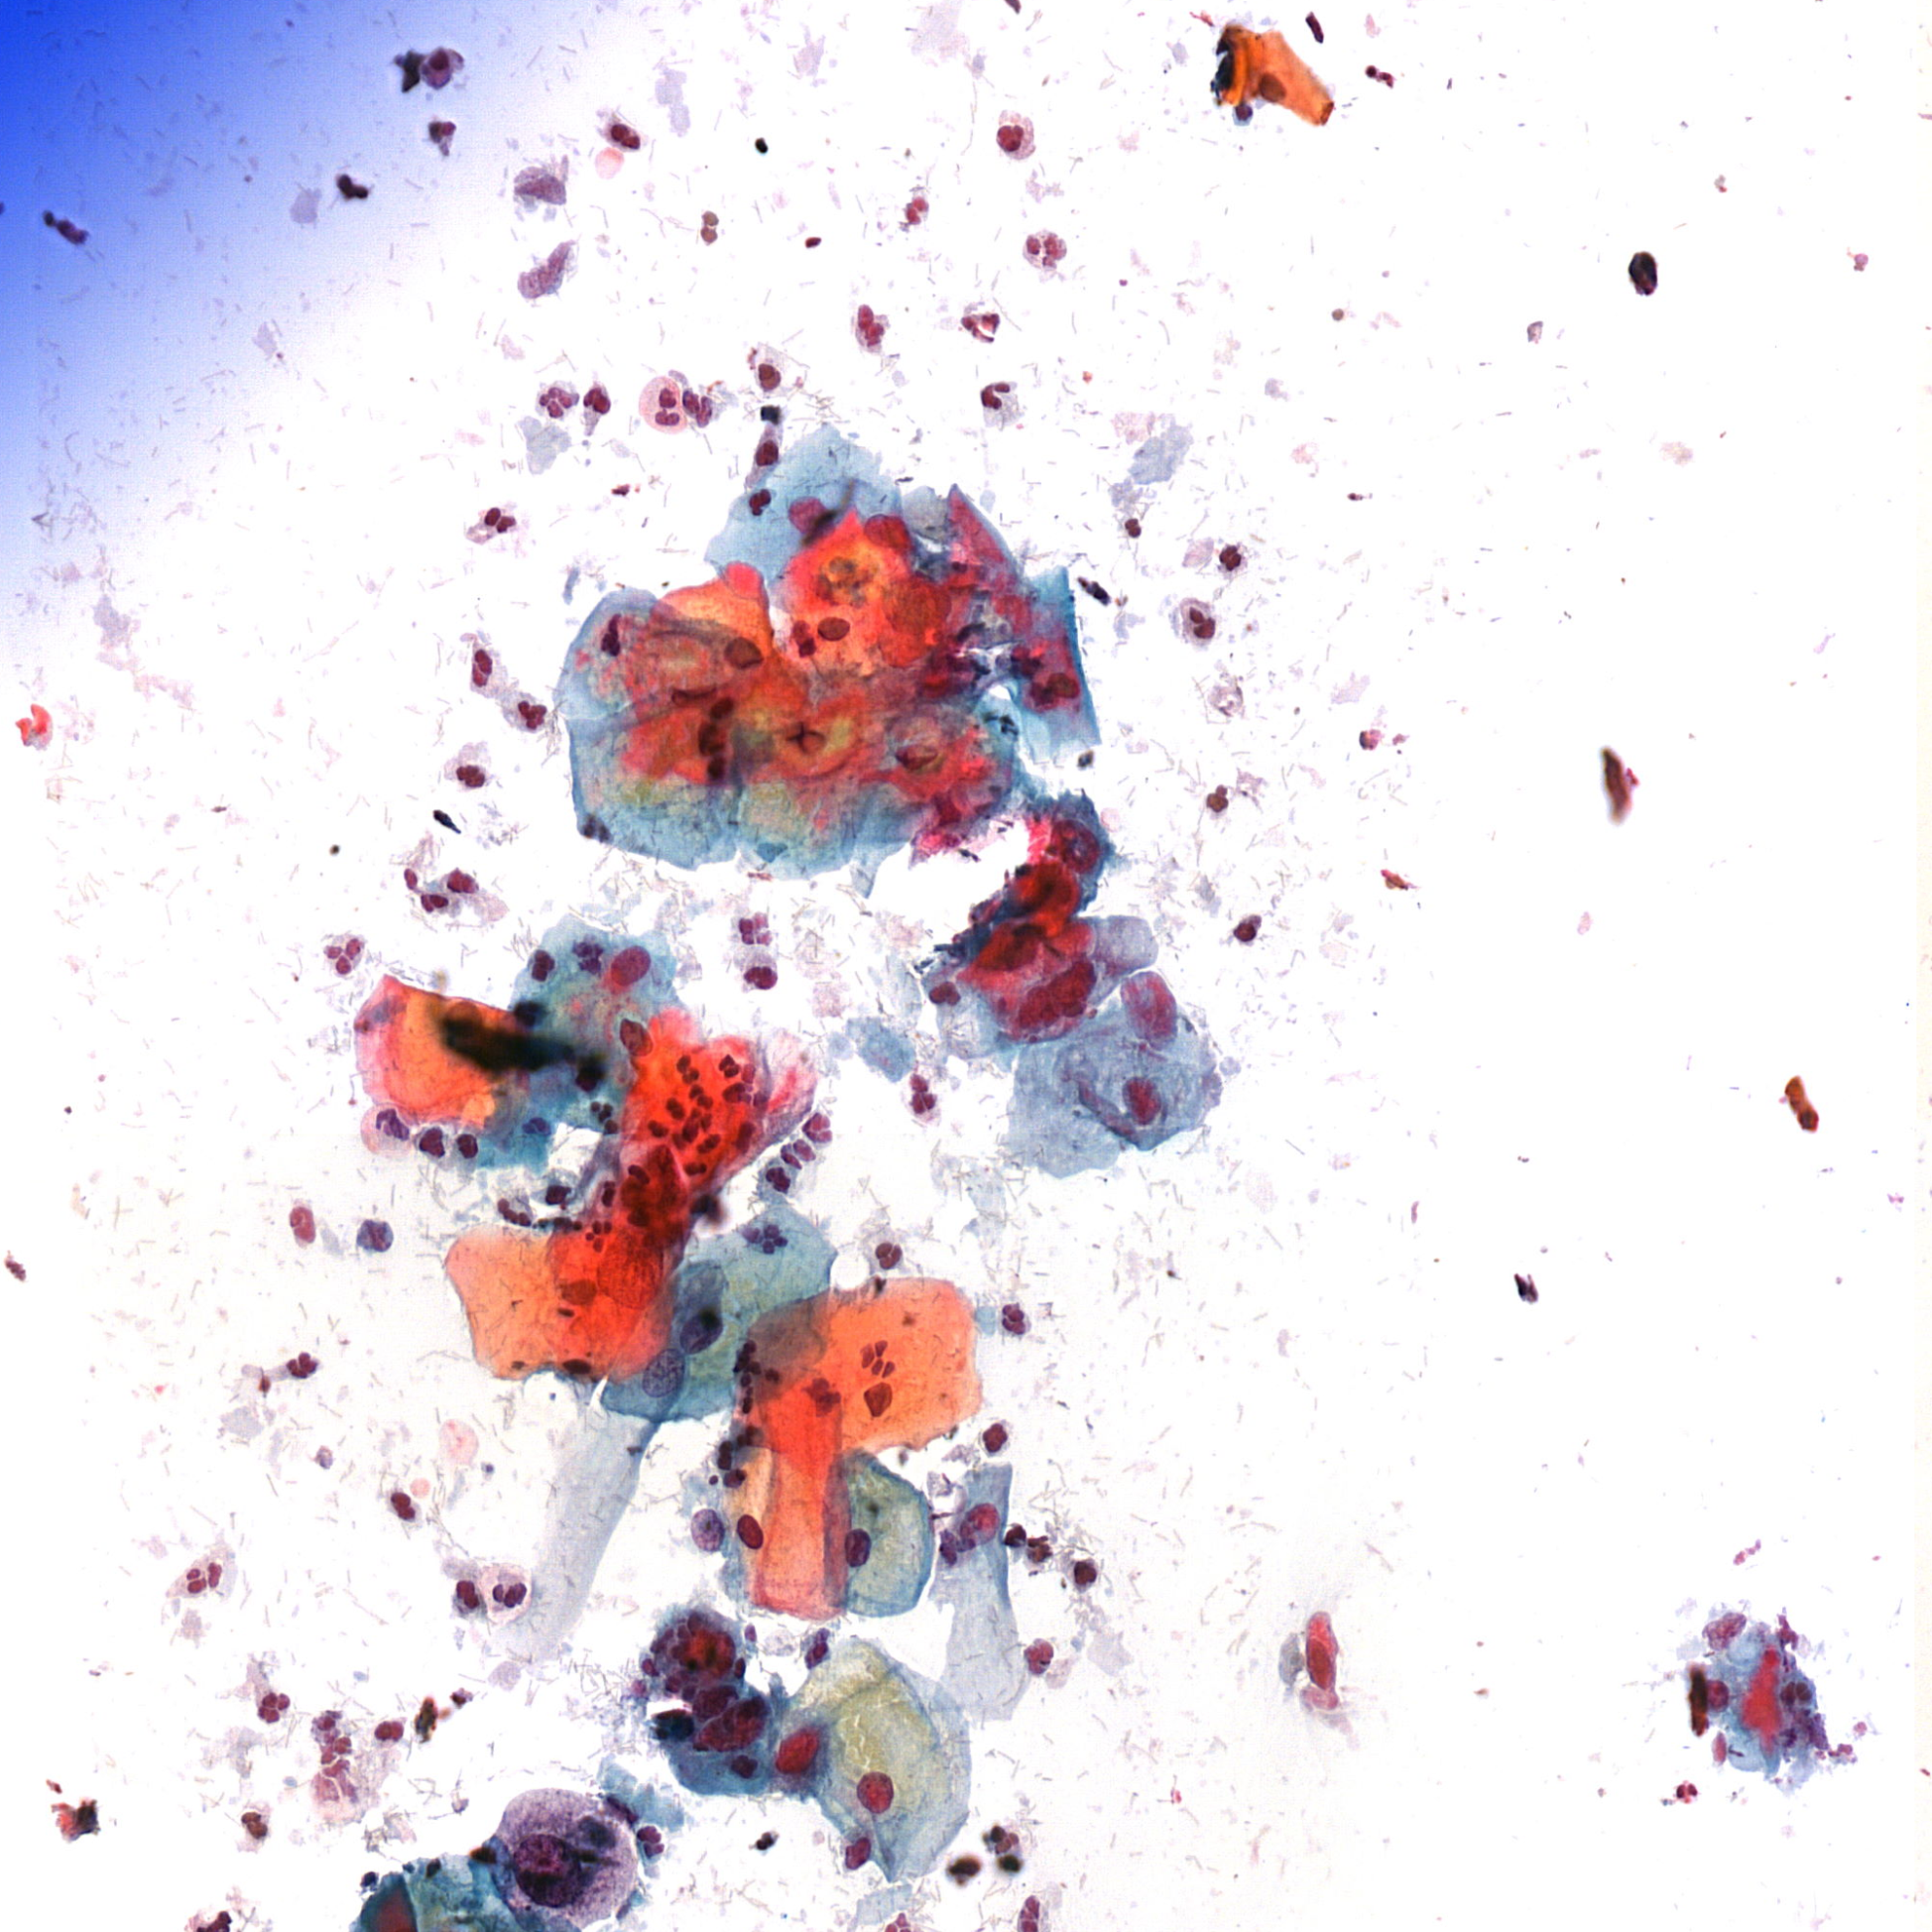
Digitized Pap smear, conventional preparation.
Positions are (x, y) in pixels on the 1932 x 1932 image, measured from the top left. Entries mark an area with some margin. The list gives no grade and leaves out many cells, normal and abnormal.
Normal cells (NILM) at (579, 1027)
Normal cells (NILM) at (724, 1313)
Normal cells (NILM) at (857, 1535)
Epithelial cell abnormality at (499, 1869)